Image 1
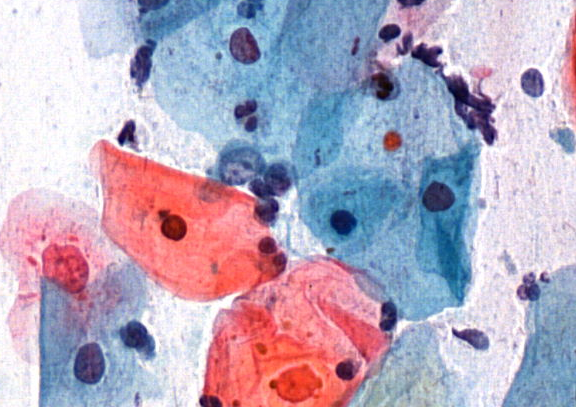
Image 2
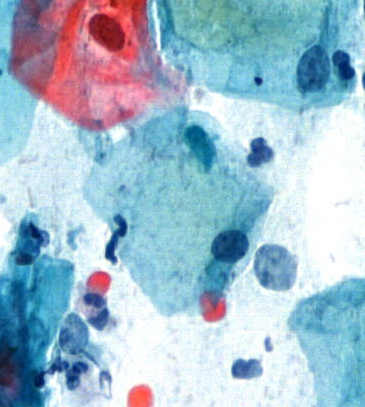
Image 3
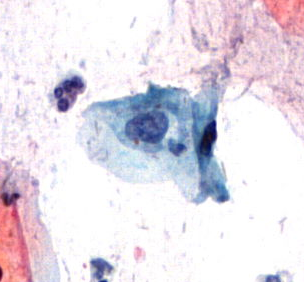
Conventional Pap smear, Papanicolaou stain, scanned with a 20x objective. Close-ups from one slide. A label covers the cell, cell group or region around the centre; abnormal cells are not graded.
{"image_1": "normal cells (NILM)", "image_2": "normal cells (NILM)", "image_3": "normal cells (NILM)"}